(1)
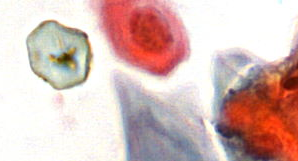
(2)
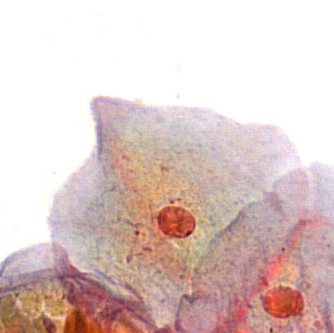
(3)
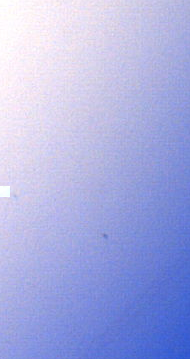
Digitized Pap smear, conventional preparation.
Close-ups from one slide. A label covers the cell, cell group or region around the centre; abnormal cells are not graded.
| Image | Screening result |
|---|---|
| 1 | epithelial cell abnormality |
| 2 | negative for intraepithelial lesion or malignancy (NILM) |
| 3 | unsuitable for assessment |